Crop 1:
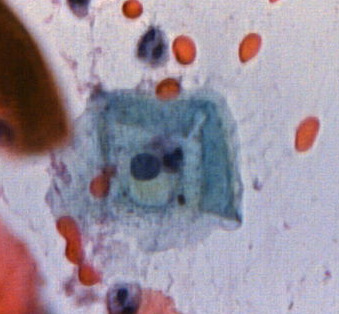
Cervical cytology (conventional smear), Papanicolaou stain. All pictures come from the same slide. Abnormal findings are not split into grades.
Interpretation: normal, NILM.
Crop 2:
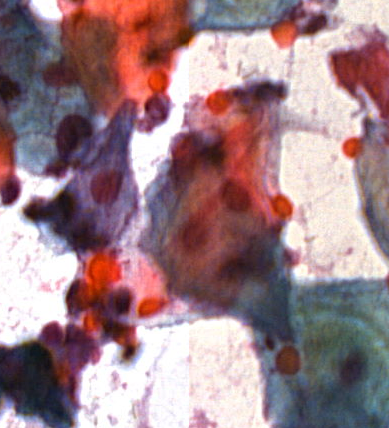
Interpretation: normal, NILM.
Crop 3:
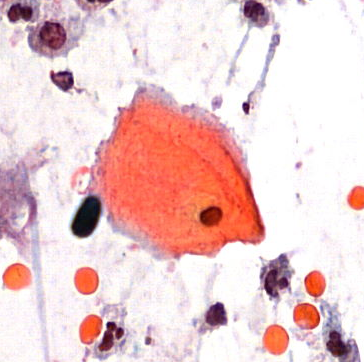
Interpretation: normal, NILM.
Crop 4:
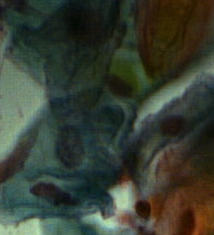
Normal, NILM.
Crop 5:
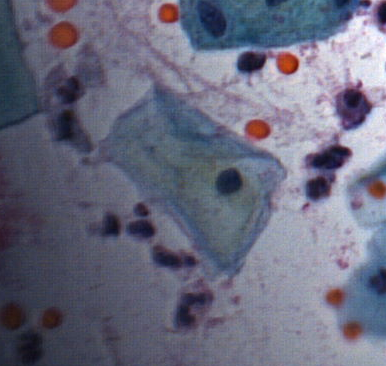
Classified as normal, NILM.
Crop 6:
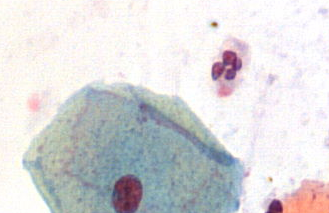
Read as normal, NILM.